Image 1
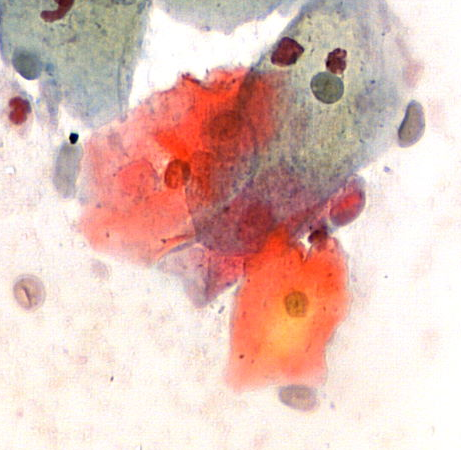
Conventional Pap smear, Papanicolaou stain, scanned with a 20x objective.
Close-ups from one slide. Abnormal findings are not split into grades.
Interpretation: no epithelial abnormality (NILM).
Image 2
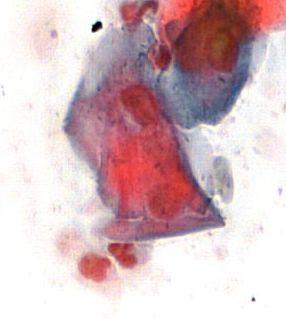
Classified as abnormal epithelial cells.
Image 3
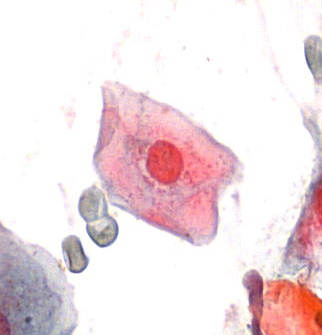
No epithelial abnormality (NILM).
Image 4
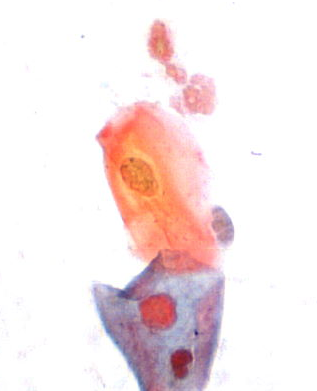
Interpretation: no epithelial abnormality (NILM).
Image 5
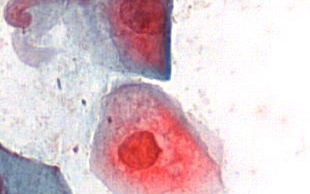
Interpretation: no epithelial abnormality (NILM).